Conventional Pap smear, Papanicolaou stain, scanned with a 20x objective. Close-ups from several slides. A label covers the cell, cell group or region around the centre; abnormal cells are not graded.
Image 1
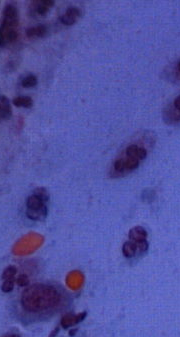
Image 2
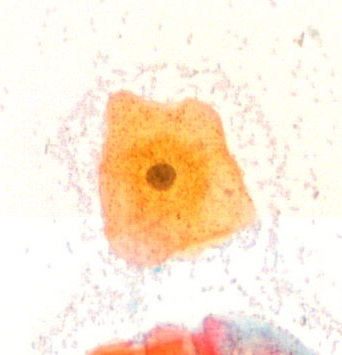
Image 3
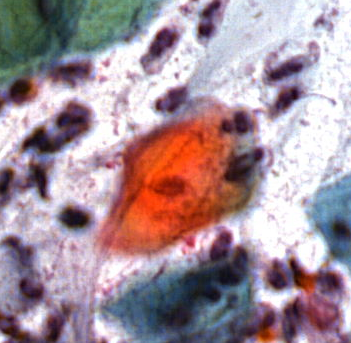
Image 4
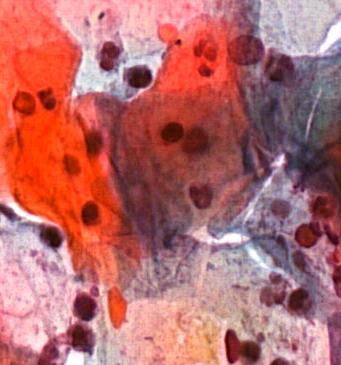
Image 1: unsuitable for assessment
Image 2: no epithelial abnormality (NILM)
Image 3: no epithelial abnormality (NILM)
Image 4: no epithelial abnormality (NILM)